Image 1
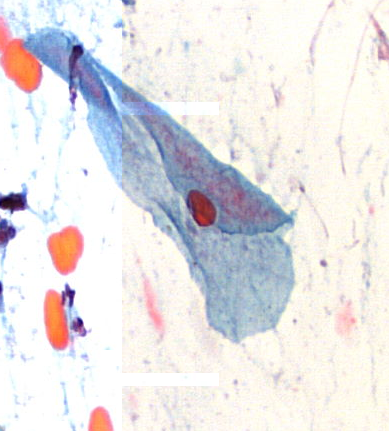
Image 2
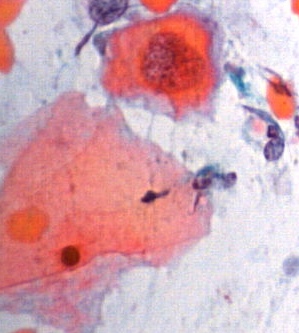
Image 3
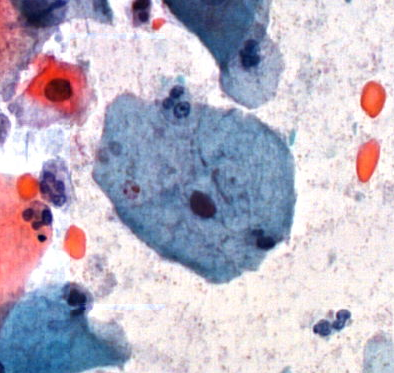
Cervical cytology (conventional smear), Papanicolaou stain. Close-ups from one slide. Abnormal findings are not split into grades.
Image 1: no epithelial abnormality (NILM)
Image 2: abnormal epithelial cells
Image 3: no epithelial abnormality (NILM)